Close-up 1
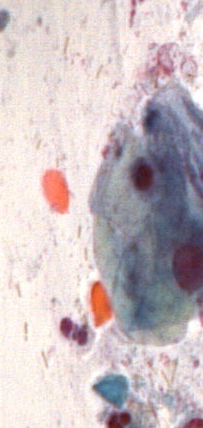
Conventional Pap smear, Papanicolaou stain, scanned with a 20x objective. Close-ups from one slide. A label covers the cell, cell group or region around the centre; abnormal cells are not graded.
{"screening_result": "not interpretable"}
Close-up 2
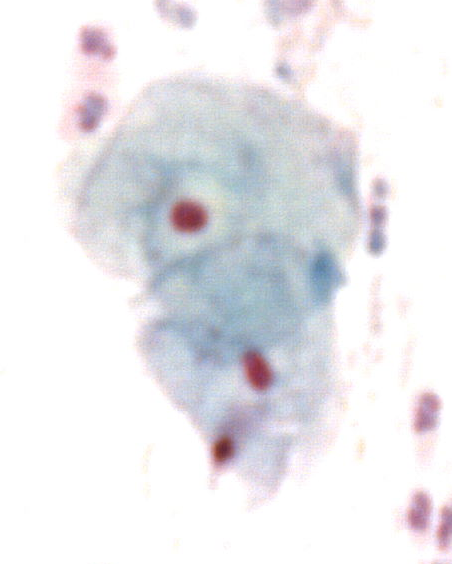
{"screening_result": "not interpretable"}
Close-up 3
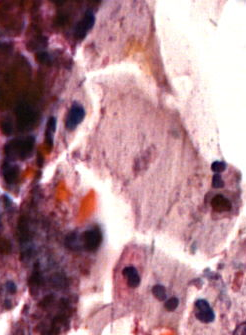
{"screening_result": "not interpretable"}
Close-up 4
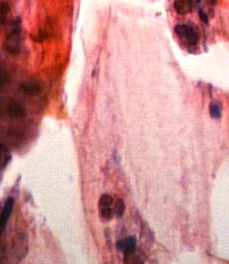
{"screening_result": "not interpretable"}